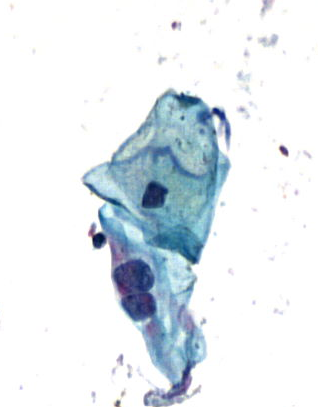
Papanicolaou-stained cervical smear.
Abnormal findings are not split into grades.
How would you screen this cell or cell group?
Classified as epithelial cell abnormality.